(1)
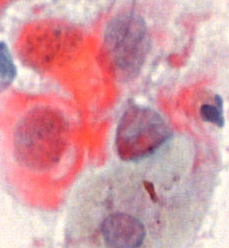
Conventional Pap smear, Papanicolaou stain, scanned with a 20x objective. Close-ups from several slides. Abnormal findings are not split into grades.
Screening result: abnormal epithelial cells
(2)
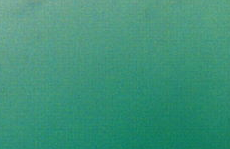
Screening result: not interpretable
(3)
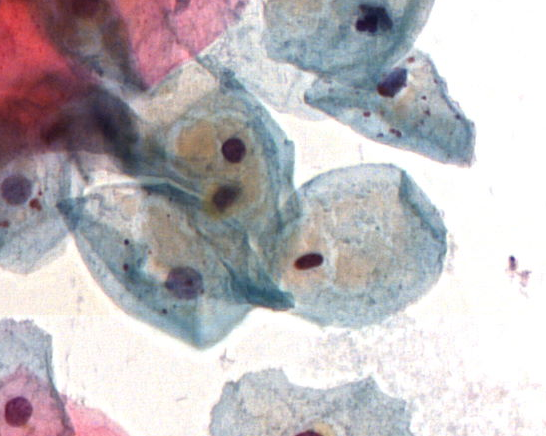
Screening result: no epithelial abnormality (NILM)
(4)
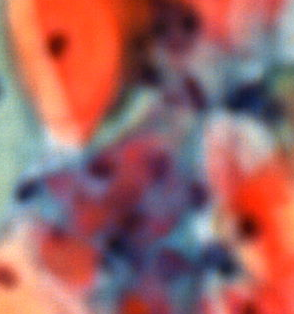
Screening result: not interpretable
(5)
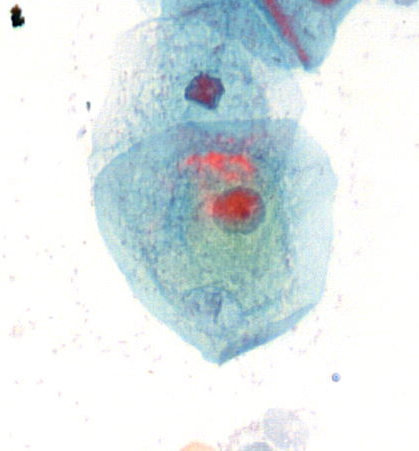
Screening result: no epithelial abnormality (NILM)
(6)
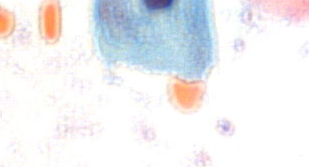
Screening result: not interpretable